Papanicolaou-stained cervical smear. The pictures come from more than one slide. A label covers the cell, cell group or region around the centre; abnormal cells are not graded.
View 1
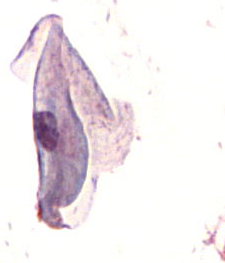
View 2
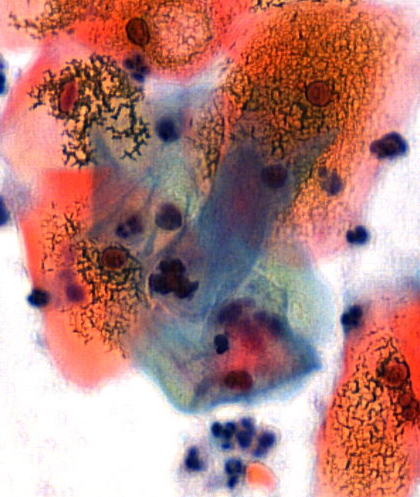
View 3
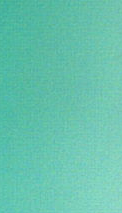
View 1: no epithelial abnormality (NILM)
View 2: not interpretable
View 3: not interpretable